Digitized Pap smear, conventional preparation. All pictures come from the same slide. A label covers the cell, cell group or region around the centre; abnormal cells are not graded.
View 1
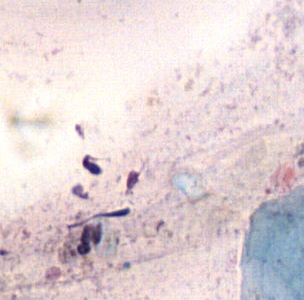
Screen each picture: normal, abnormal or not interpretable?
Seen here: not interpretable.
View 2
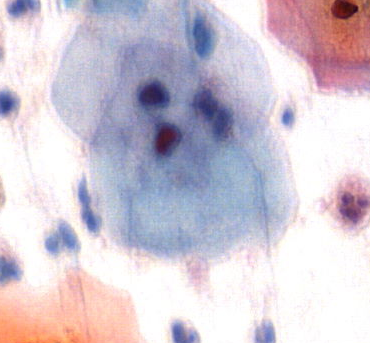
Not interpretable.
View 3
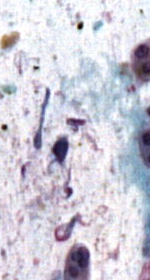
Classified as not interpretable.
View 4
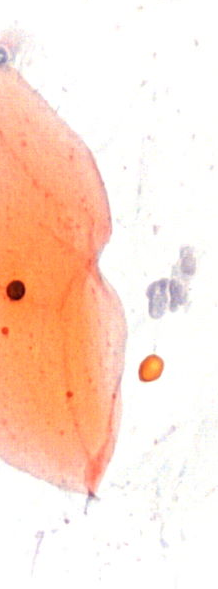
Interpretation: not interpretable.
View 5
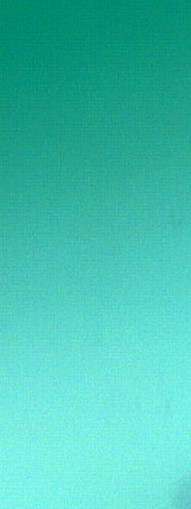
Interpretation: not interpretable.